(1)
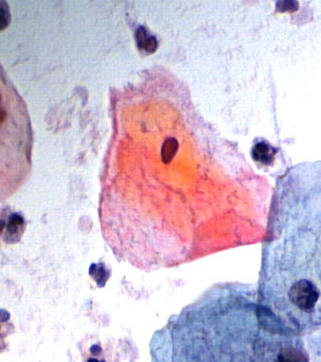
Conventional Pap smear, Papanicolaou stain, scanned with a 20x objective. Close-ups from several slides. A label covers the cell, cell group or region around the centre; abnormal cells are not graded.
Read as normal cells (NILM).
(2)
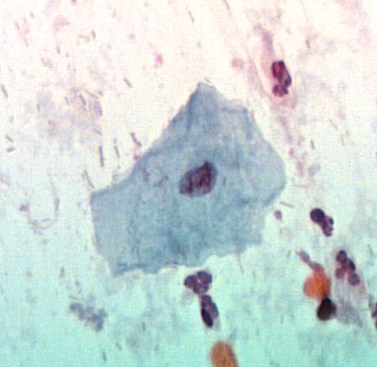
Read as normal cells (NILM).
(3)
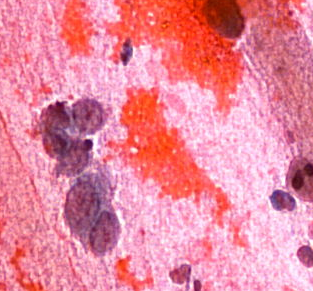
Read as not suitable for evaluation.